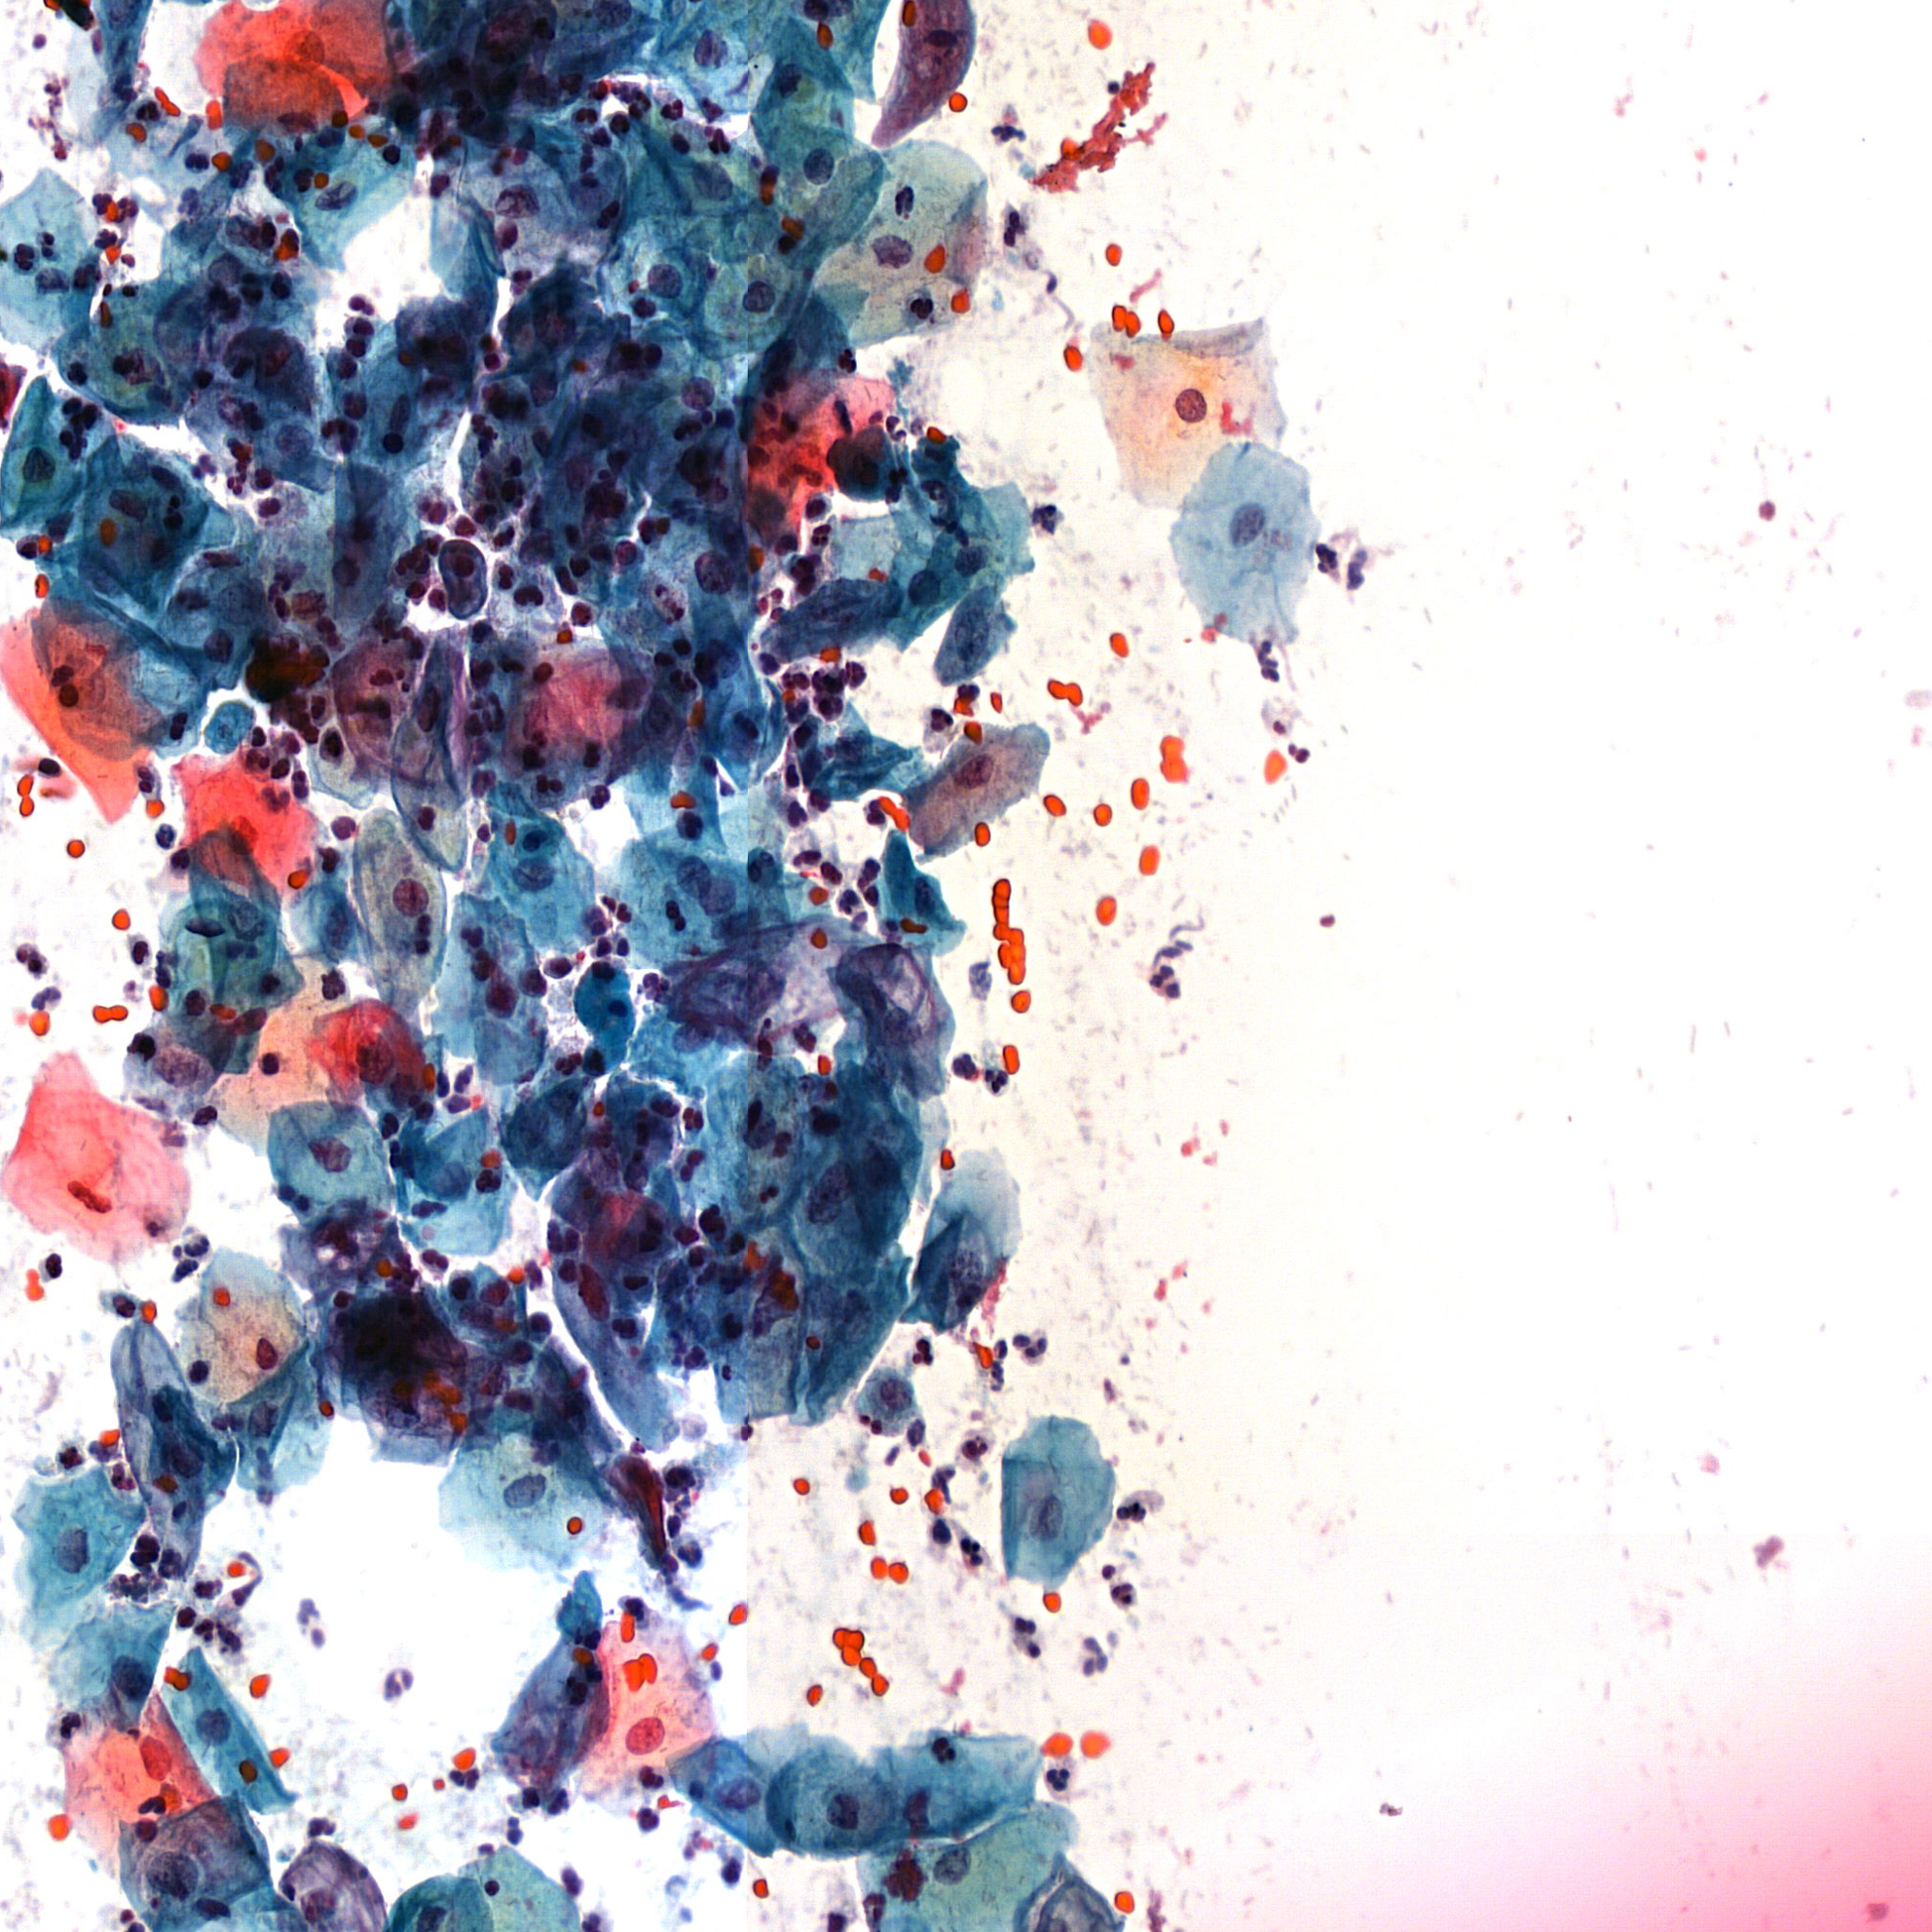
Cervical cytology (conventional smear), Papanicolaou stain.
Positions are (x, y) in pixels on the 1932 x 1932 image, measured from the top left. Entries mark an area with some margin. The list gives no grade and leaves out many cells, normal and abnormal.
Negative for intraepithelial lesion or malignancy (NILM): (1199, 387); (1247, 542); (927, 573); (527, 896); (215, 969); (292, 1148); (114, 1174); (218, 1384); (1058, 1502)